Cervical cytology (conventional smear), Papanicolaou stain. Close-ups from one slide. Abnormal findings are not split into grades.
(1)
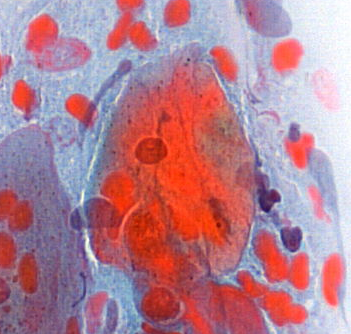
Interpretation: normal, NILM.
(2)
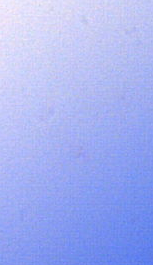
Seen here: not suitable for evaluation.
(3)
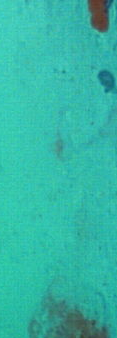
Seen here: not suitable for evaluation.
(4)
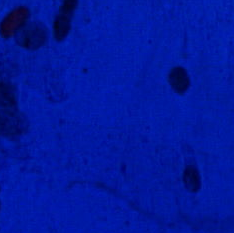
Interpretation: not suitable for evaluation.
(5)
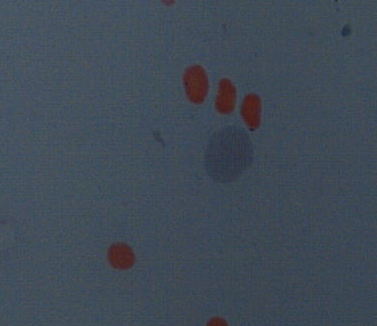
Interpretation: not suitable for evaluation.
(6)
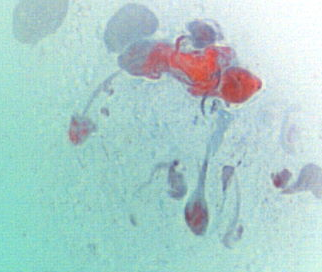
Classified as not suitable for evaluation.
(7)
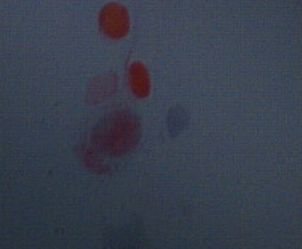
Classified as not suitable for evaluation.
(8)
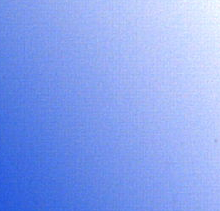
Read as not suitable for evaluation.